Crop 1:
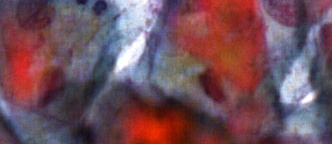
Conventional Pap smear, Papanicolaou stain, scanned with a 20x objective.
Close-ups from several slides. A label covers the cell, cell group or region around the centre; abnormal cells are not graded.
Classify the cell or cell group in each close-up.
Not interpretable.
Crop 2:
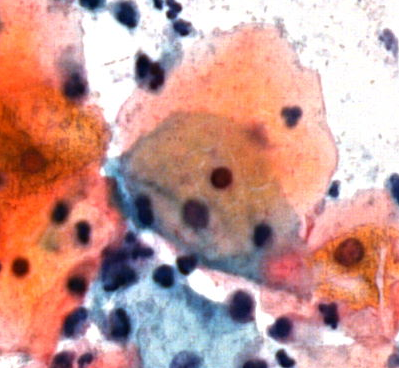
Seen here: negative for intraepithelial lesion or malignancy (NILM).
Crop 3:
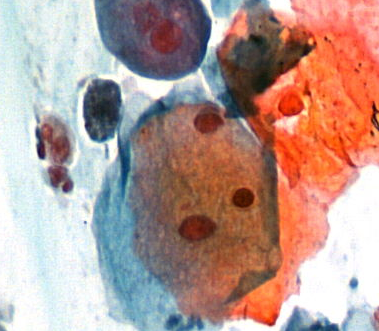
Negative for intraepithelial lesion or malignancy (NILM).
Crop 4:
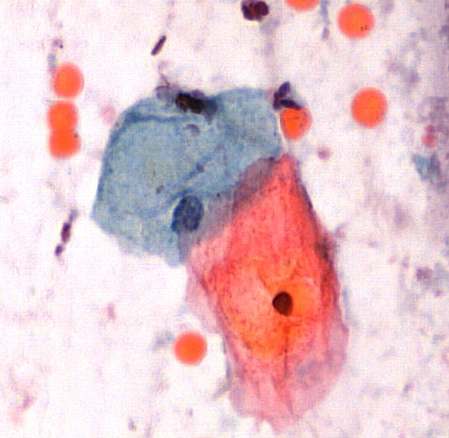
Interpretation: negative for intraepithelial lesion or malignancy (NILM).
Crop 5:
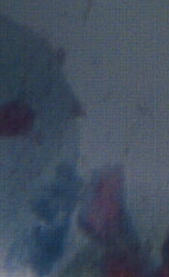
Classified as not interpretable.
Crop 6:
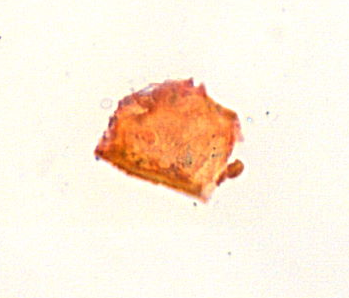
Read as not interpretable.
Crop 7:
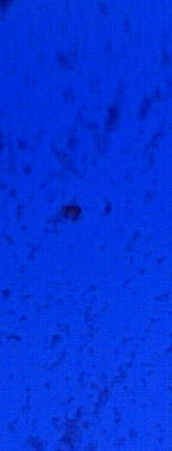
Seen here: not interpretable.
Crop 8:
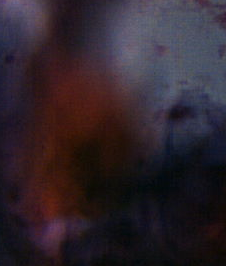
Seen here: not interpretable.